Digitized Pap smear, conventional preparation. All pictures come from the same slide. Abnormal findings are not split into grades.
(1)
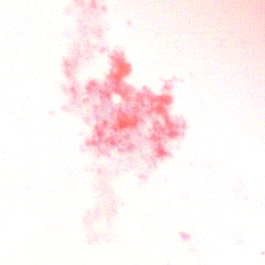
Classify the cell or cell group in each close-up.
Not interpretable.
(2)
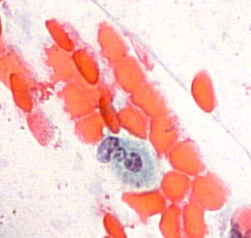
Interpretation: not interpretable.
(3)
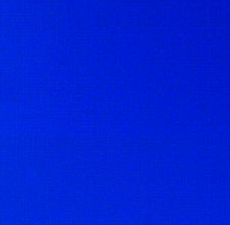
Interpretation: not interpretable.
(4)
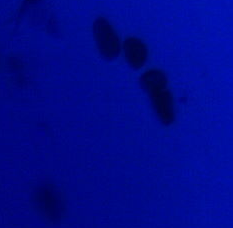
Classified as not interpretable.